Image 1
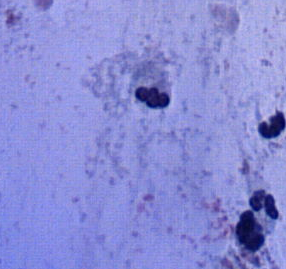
Cervical cytology (conventional smear), Papanicolaou stain.
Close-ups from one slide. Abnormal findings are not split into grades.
Unsuitable for assessment.
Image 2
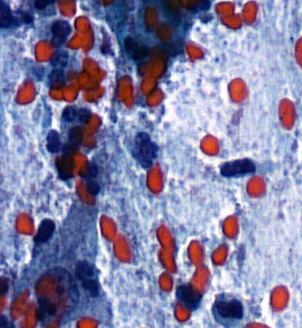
Classified as unsuitable for assessment.
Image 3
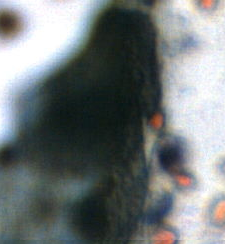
Unsuitable for assessment.
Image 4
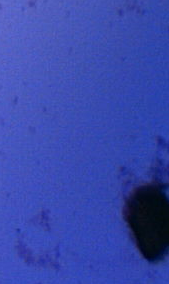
Seen here: unsuitable for assessment.
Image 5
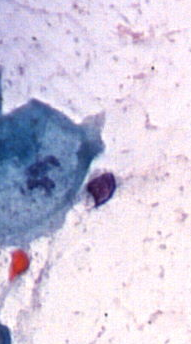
Classified as unsuitable for assessment.
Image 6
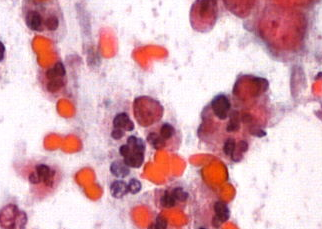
Unsuitable for assessment.